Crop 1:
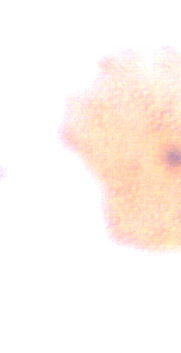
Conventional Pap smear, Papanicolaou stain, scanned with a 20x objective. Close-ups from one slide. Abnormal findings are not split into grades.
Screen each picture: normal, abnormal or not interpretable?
Interpretation: unsuitable for assessment.
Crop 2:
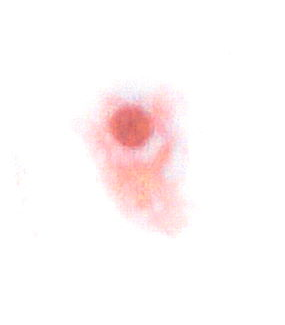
Read as unsuitable for assessment.
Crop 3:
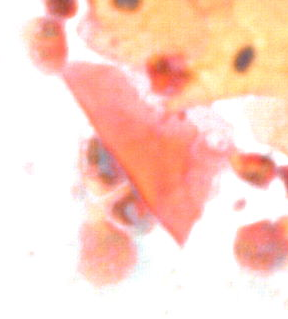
Read as unsuitable for assessment.
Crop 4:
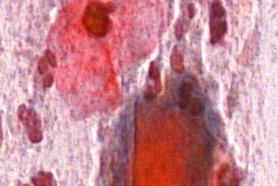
Interpretation: unsuitable for assessment.
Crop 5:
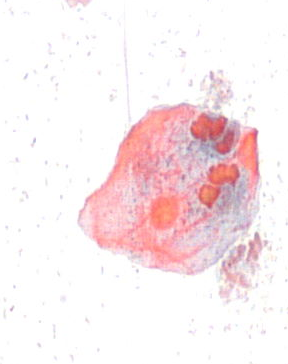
No epithelial abnormality (NILM).
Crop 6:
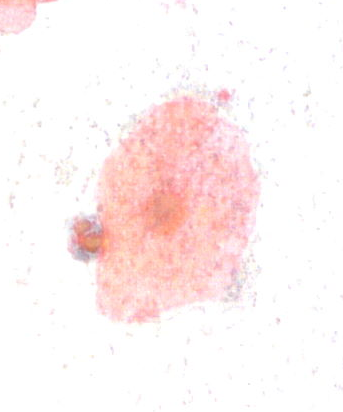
Unsuitable for assessment.